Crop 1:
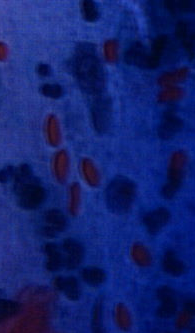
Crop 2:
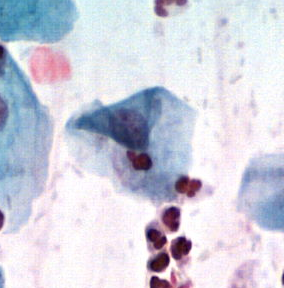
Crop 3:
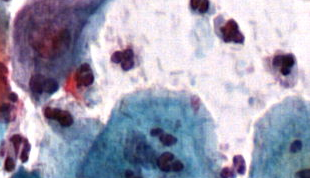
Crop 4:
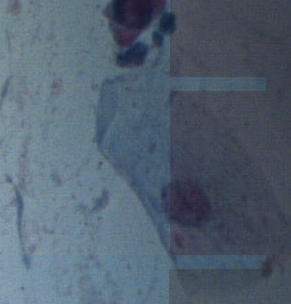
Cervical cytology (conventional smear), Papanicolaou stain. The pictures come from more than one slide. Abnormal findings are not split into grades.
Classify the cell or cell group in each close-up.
Crop 1: unsuitable for assessment
Crop 2: negative for intraepithelial lesion or malignancy (NILM)
Crop 3: unsuitable for assessment
Crop 4: unsuitable for assessment